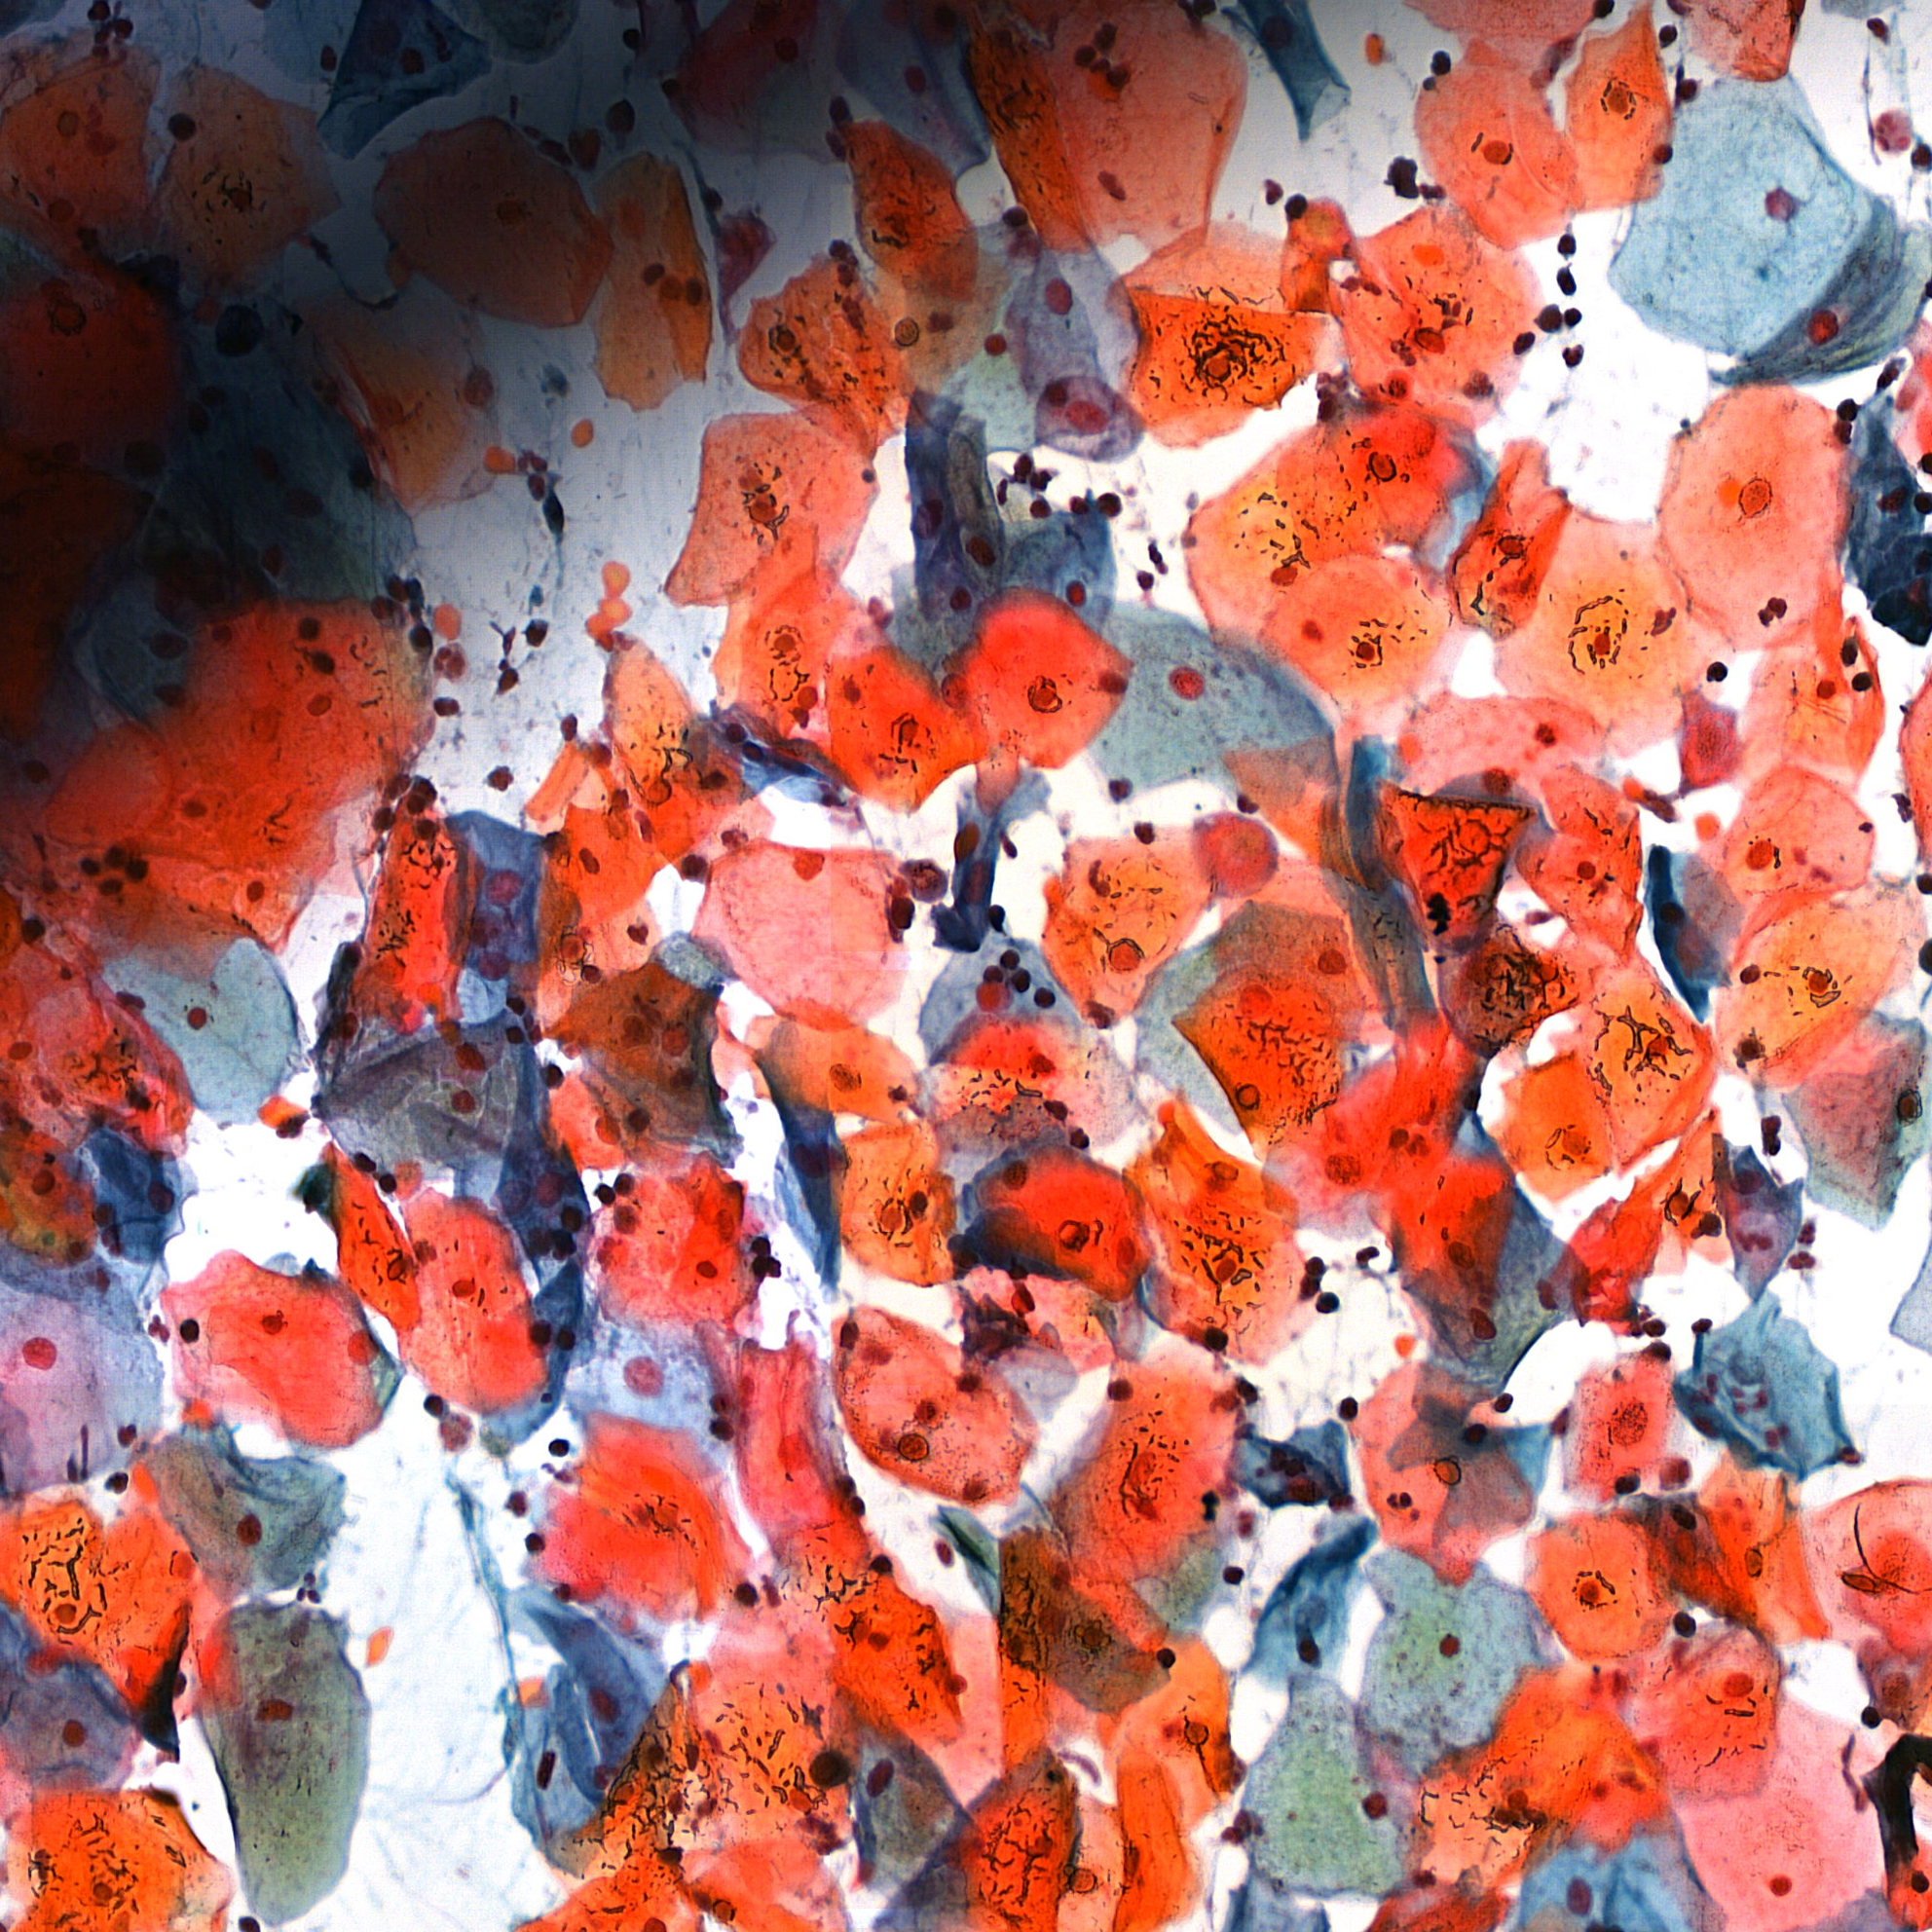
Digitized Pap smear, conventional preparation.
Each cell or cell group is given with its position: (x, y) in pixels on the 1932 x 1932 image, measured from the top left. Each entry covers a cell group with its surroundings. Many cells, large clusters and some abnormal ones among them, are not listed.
Normal cells (NILM) at (1728, 239)
Normal cells (NILM) at (1222, 704)
Normal cells (NILM) at (1700, 926)
Normal cells (NILM) at (200, 1015)
Normal cells (NILM) at (662, 1095)
Normal cells (NILM) at (422, 1097)